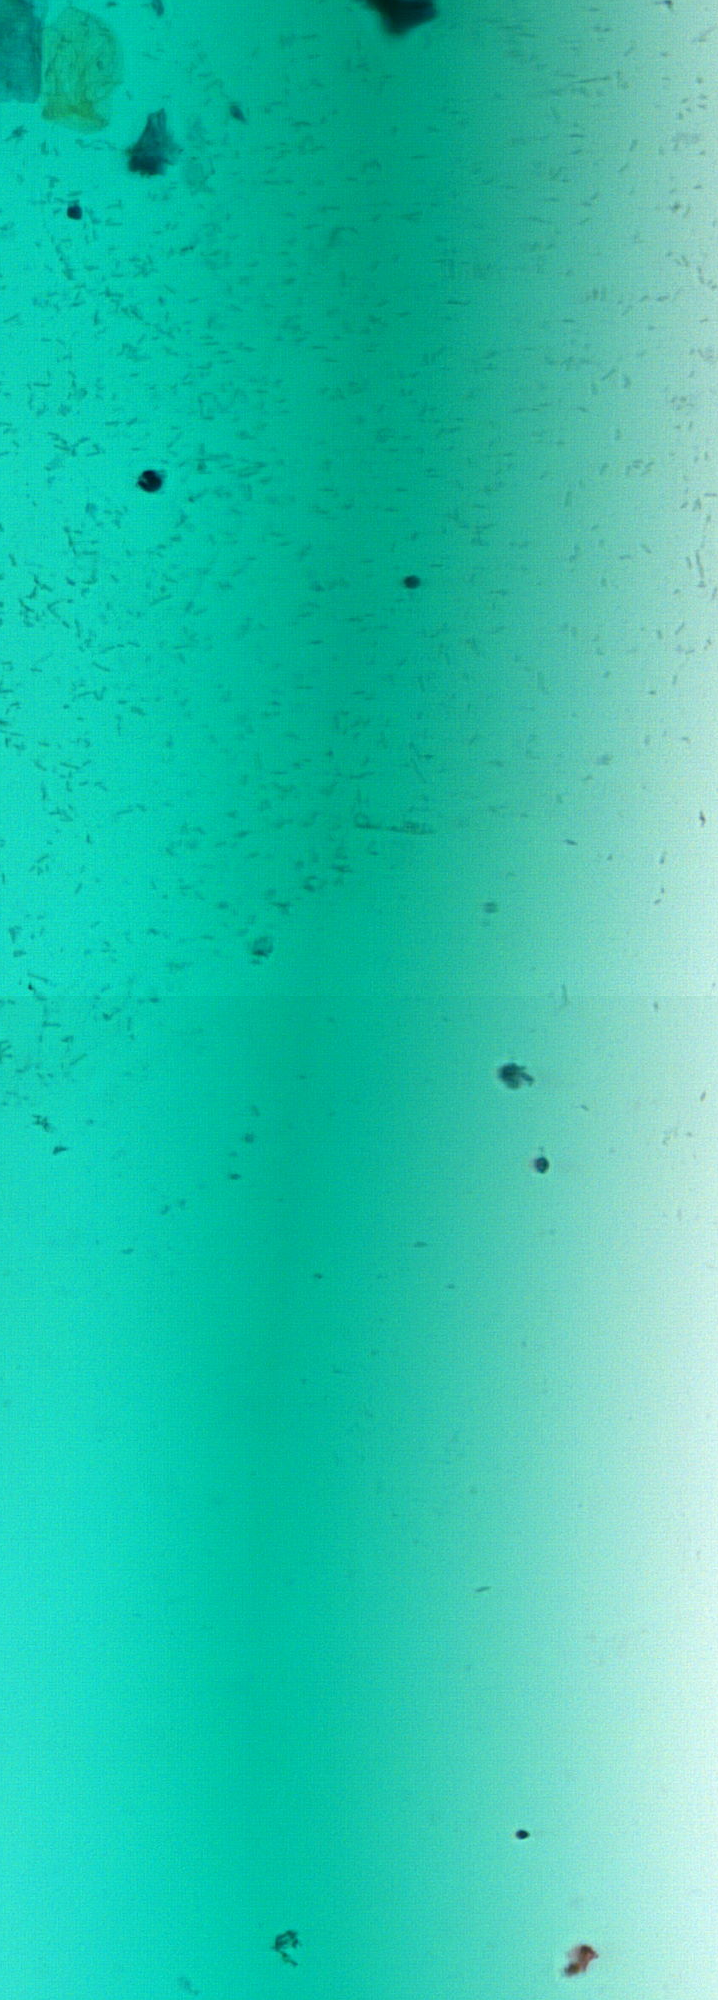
Cervical cytology (conventional smear), Papanicolaou stain.
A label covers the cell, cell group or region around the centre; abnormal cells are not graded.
Not interpretable.